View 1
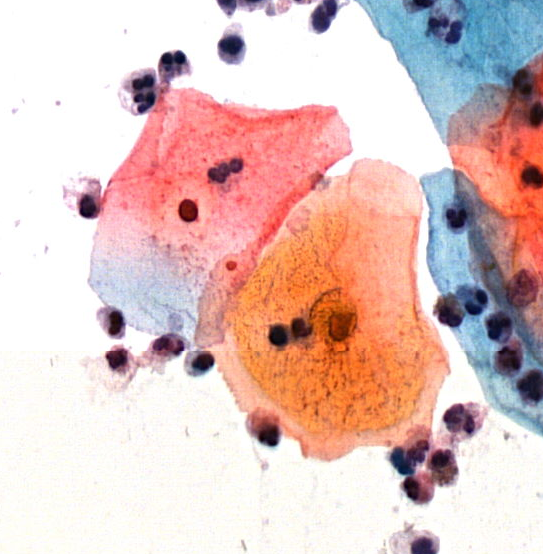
Digitized Pap smear, conventional preparation.
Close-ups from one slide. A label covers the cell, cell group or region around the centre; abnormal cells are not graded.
Classified as normal, NILM.
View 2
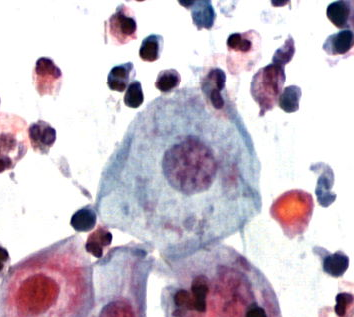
Seen here: abnormal cells (epithelial cell abnormality).
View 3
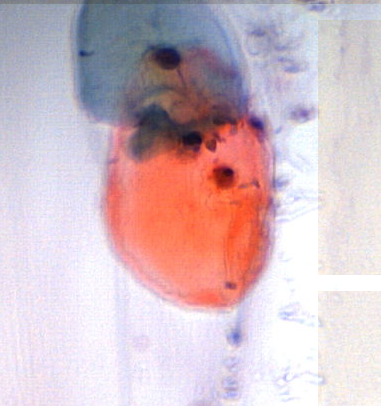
Read as normal, NILM.
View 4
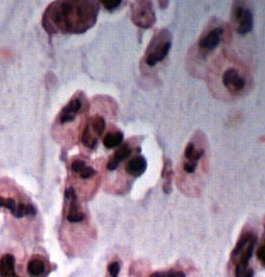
Classified as normal, NILM.